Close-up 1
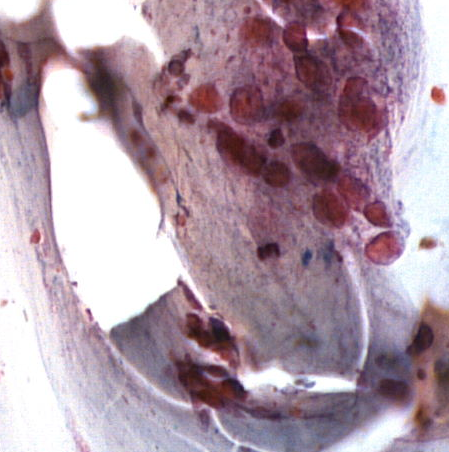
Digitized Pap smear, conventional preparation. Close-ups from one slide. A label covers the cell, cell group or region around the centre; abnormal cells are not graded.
Screening result: no epithelial abnormality (NILM)
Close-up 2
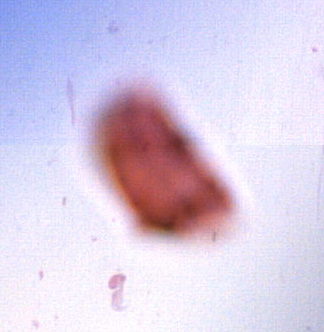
Screening result: not interpretable
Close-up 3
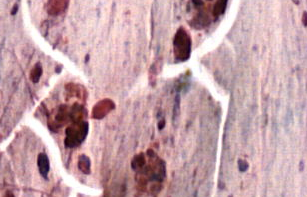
Screening result: not interpretable
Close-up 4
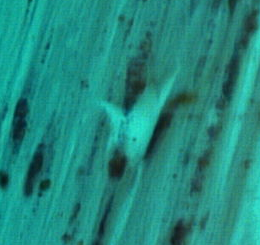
Screening result: not interpretable
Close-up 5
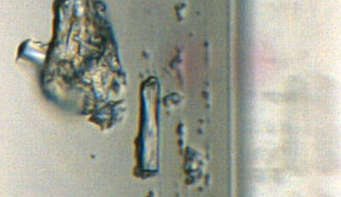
Screening result: not interpretable
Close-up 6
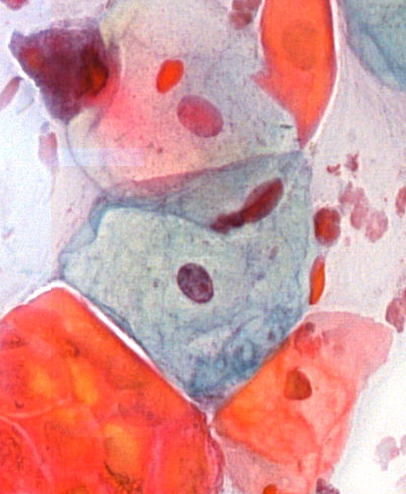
Screening result: no epithelial abnormality (NILM)
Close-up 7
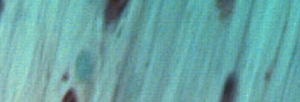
Screening result: not interpretable
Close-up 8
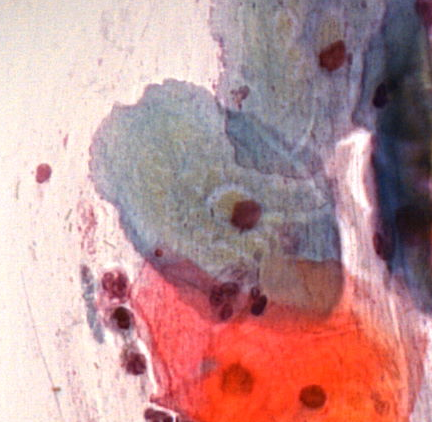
Screening result: no epithelial abnormality (NILM)